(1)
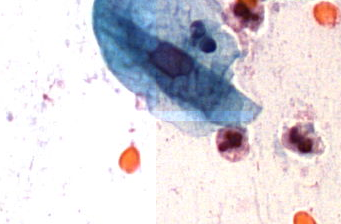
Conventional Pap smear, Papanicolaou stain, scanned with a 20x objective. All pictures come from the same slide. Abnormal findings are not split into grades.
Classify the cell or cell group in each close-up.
Interpretation: not interpretable.
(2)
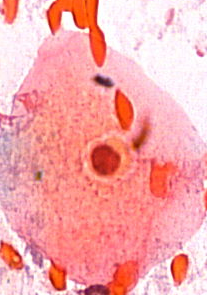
Read as negative for intraepithelial lesion or malignancy (NILM).
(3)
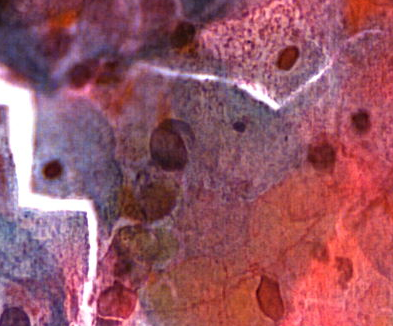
Negative for intraepithelial lesion or malignancy (NILM).
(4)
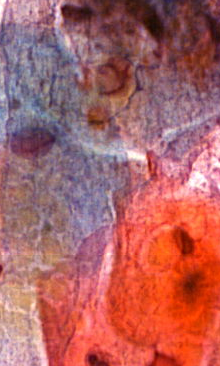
Interpretation: negative for intraepithelial lesion or malignancy (NILM).
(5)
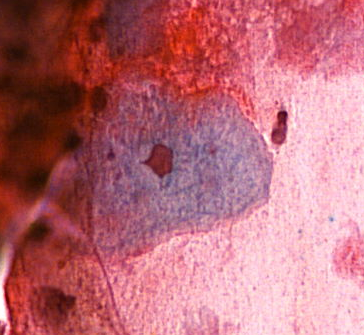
Read as negative for intraepithelial lesion or malignancy (NILM).
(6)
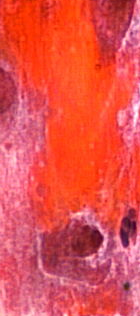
Not interpretable.
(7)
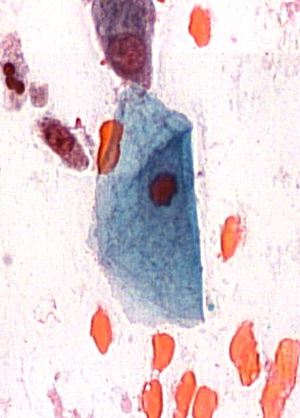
Interpretation: negative for intraepithelial lesion or malignancy (NILM).
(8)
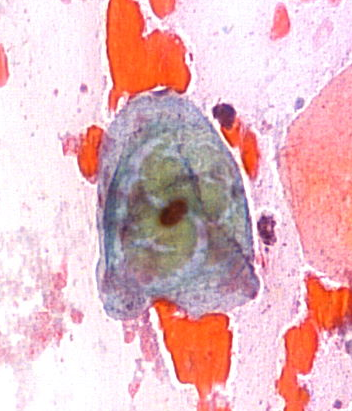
Negative for intraepithelial lesion or malignancy (NILM).